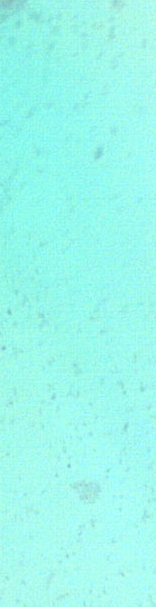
Papanicolaou-stained cervical smear.
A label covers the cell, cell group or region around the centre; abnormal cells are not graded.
Screening result: unsuitable for assessment